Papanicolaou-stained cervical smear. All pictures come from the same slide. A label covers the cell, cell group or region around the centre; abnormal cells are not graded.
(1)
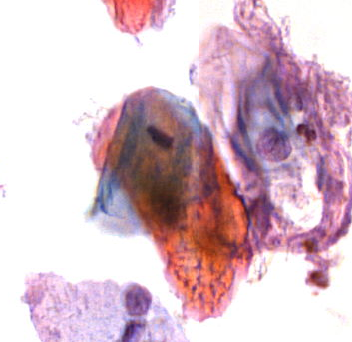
Screening result: negative for intraepithelial lesion or malignancy (NILM)
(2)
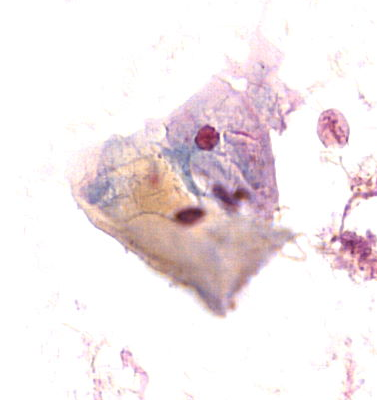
Screening result: negative for intraepithelial lesion or malignancy (NILM)
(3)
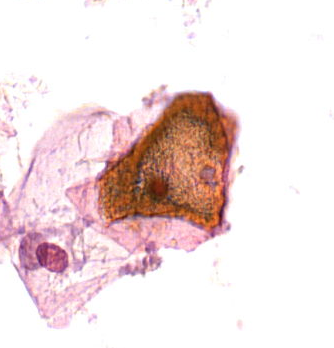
Screening result: negative for intraepithelial lesion or malignancy (NILM)
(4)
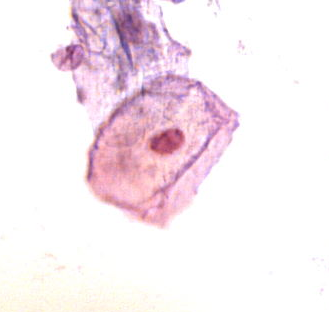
Screening result: negative for intraepithelial lesion or malignancy (NILM)
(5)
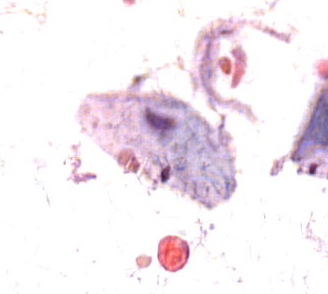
Screening result: negative for intraepithelial lesion or malignancy (NILM)
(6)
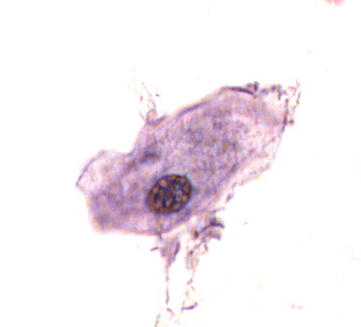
Screening result: epithelial cell abnormality
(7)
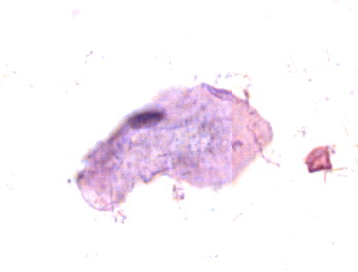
Screening result: negative for intraepithelial lesion or malignancy (NILM)
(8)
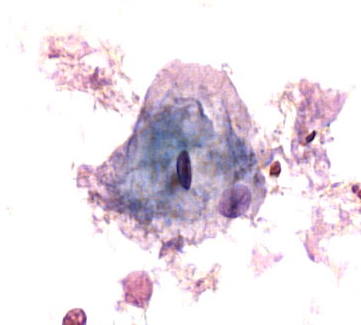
Screening result: negative for intraepithelial lesion or malignancy (NILM)